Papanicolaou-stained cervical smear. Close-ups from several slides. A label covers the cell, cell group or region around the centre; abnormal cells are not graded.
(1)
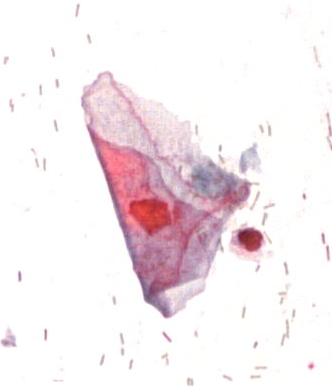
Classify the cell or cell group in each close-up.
Seen here: normal, NILM.
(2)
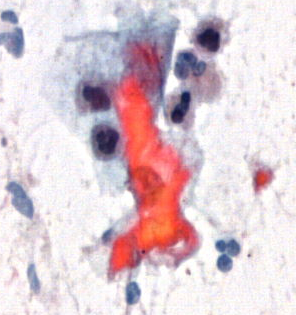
Seen here: unsuitable for assessment.
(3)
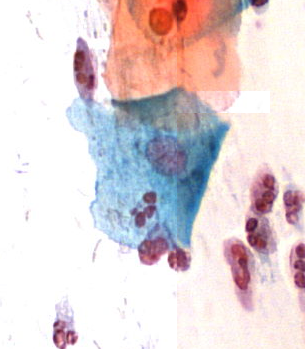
Seen here: normal, NILM.
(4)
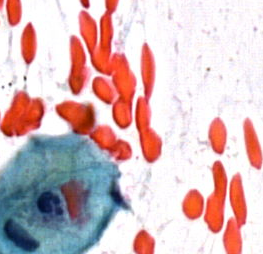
Normal, NILM.
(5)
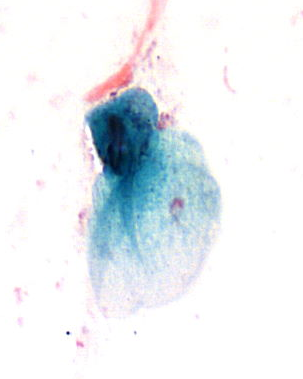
Read as abnormal epithelial cells.
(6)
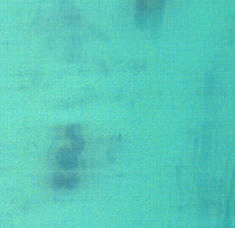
Read as unsuitable for assessment.
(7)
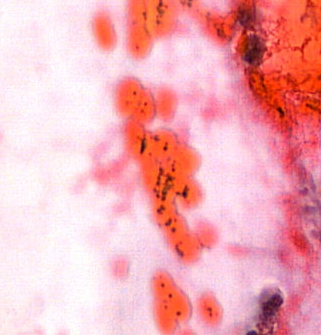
Classified as unsuitable for assessment.
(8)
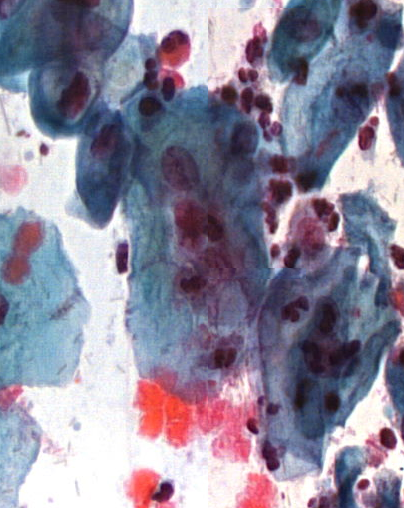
Normal, NILM.